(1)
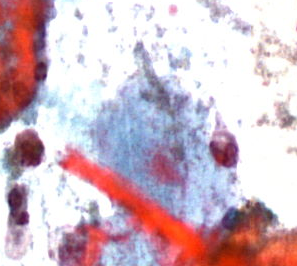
Papanicolaou-stained cervical smear.
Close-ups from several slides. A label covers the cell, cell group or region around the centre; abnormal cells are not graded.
{"screening_result": "normal cells (NILM)"}
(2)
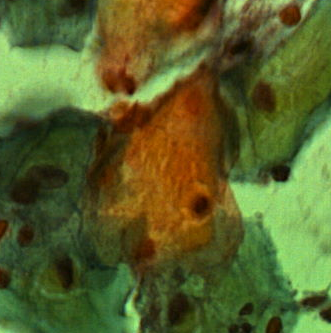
{"screening_result": "normal cells (NILM)"}
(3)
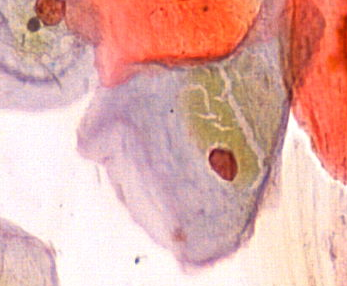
{"screening_result": "normal cells (NILM)"}
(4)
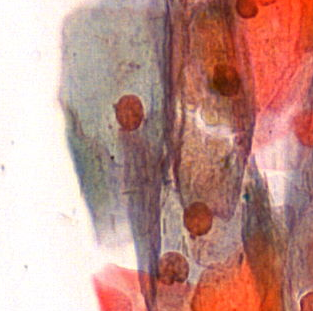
{"screening_result": "normal cells (NILM)"}
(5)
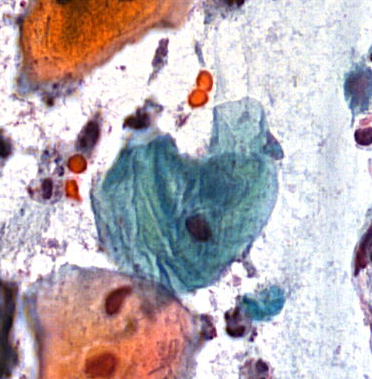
{"screening_result": "normal cells (NILM)"}
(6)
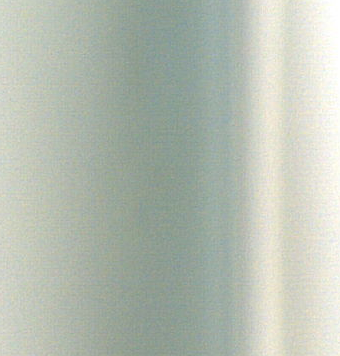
{"screening_result": "not interpretable"}